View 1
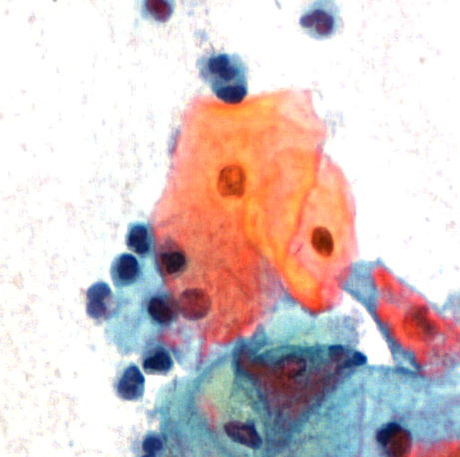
Digitized Pap smear, conventional preparation.
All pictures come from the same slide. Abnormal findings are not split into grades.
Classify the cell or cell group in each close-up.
Read as no epithelial abnormality (NILM).
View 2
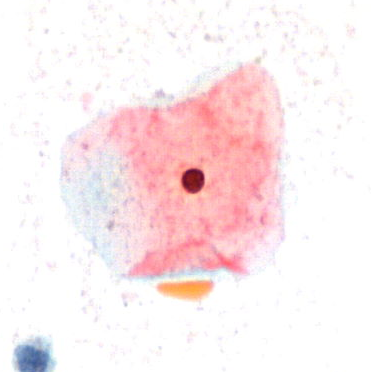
Seen here: no epithelial abnormality (NILM).
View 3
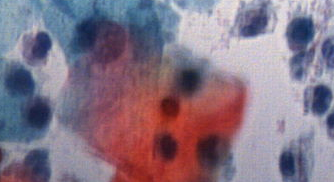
Seen here: no epithelial abnormality (NILM).
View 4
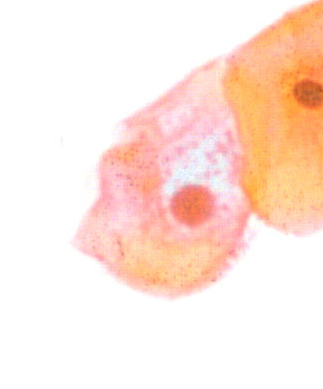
Read as no epithelial abnormality (NILM).
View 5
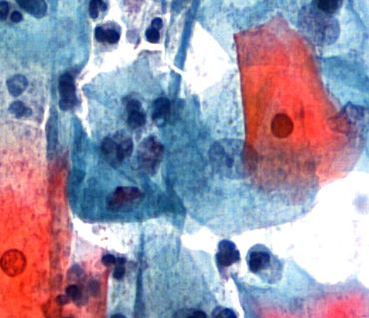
No epithelial abnormality (NILM).